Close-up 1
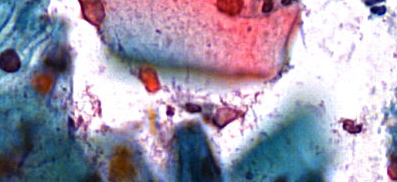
Papanicolaou-stained cervical smear.
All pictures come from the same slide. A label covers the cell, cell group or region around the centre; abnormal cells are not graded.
Screening result: not suitable for evaluation
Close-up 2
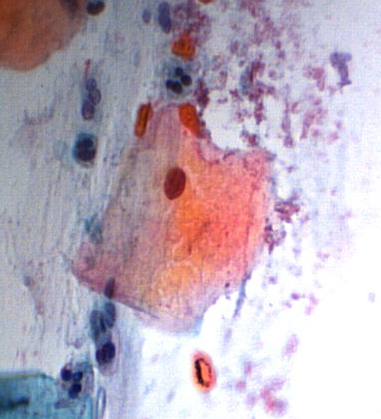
Screening result: no epithelial abnormality (NILM)